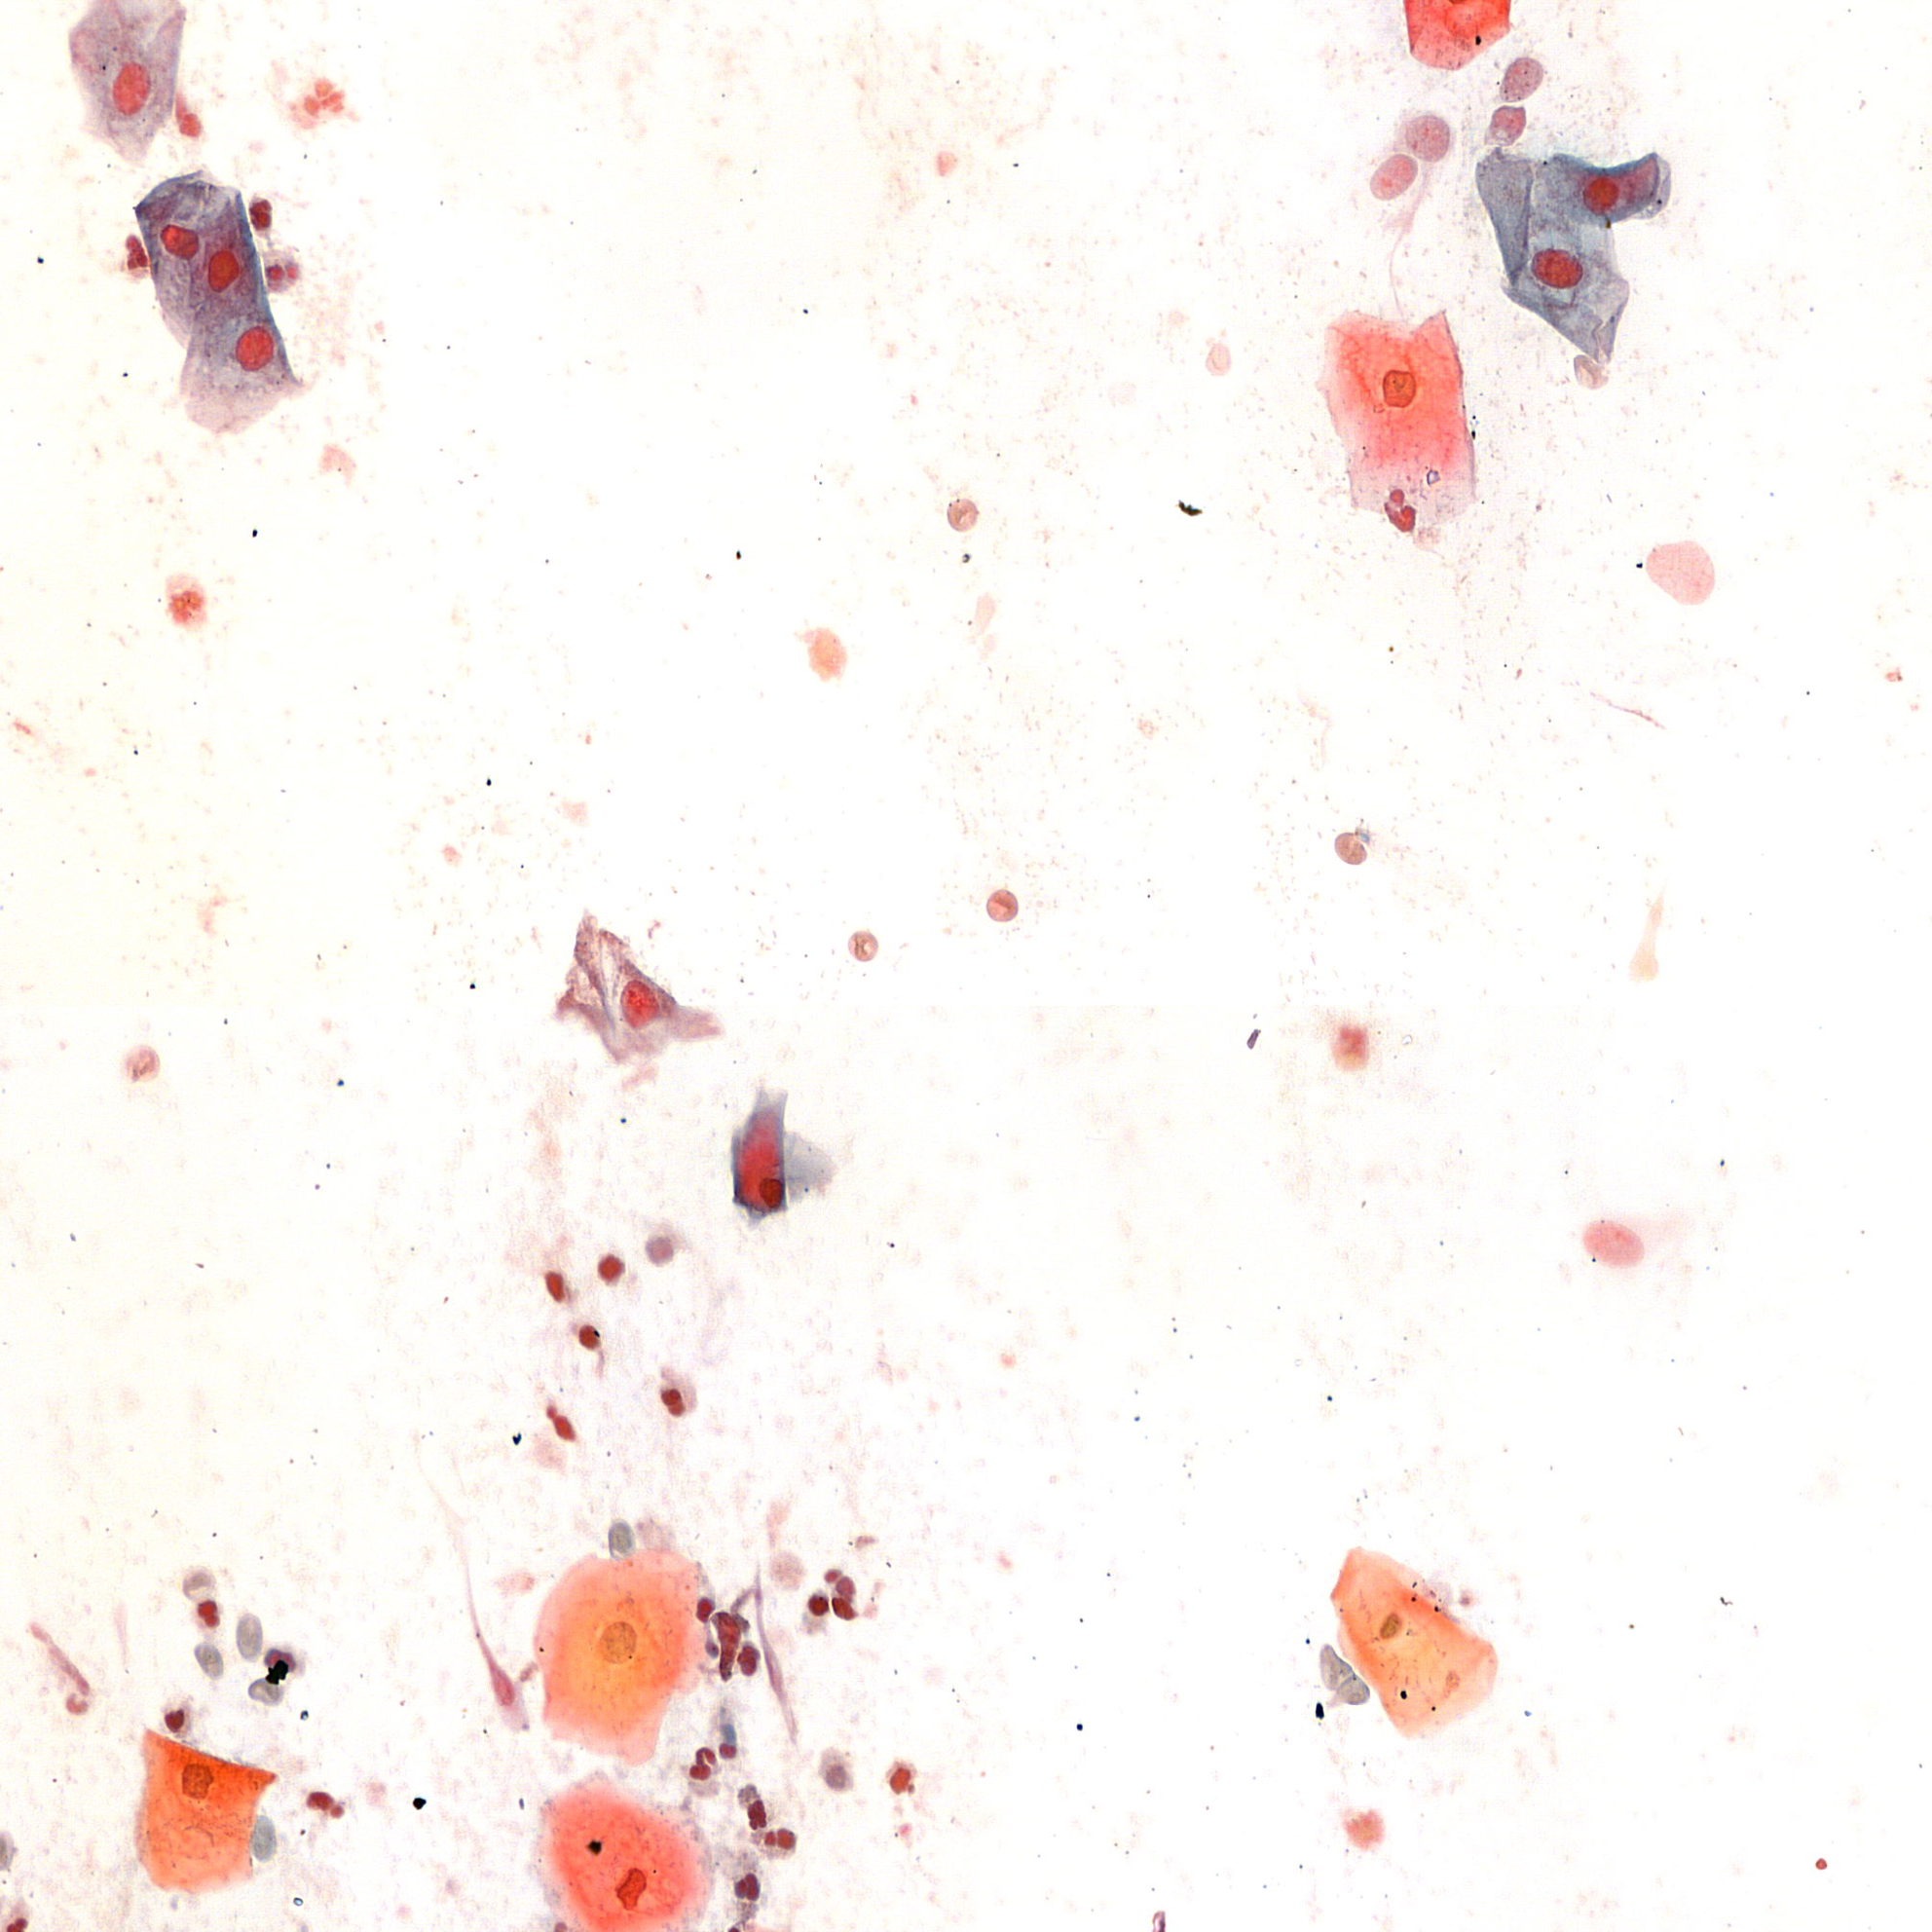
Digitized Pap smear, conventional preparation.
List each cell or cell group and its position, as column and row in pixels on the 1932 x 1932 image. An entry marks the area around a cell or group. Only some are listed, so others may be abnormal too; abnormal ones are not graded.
- column 112, row 66: normal cells (NILM)
- column 1400, row 422: normal cells (NILM)
- column 1412, row 1640: normal cells (NILM)
- column 631, row 1654: normal cells (NILM)
- column 207, row 1826: normal cells (NILM)
- column 629, row 1871: normal cells (NILM)